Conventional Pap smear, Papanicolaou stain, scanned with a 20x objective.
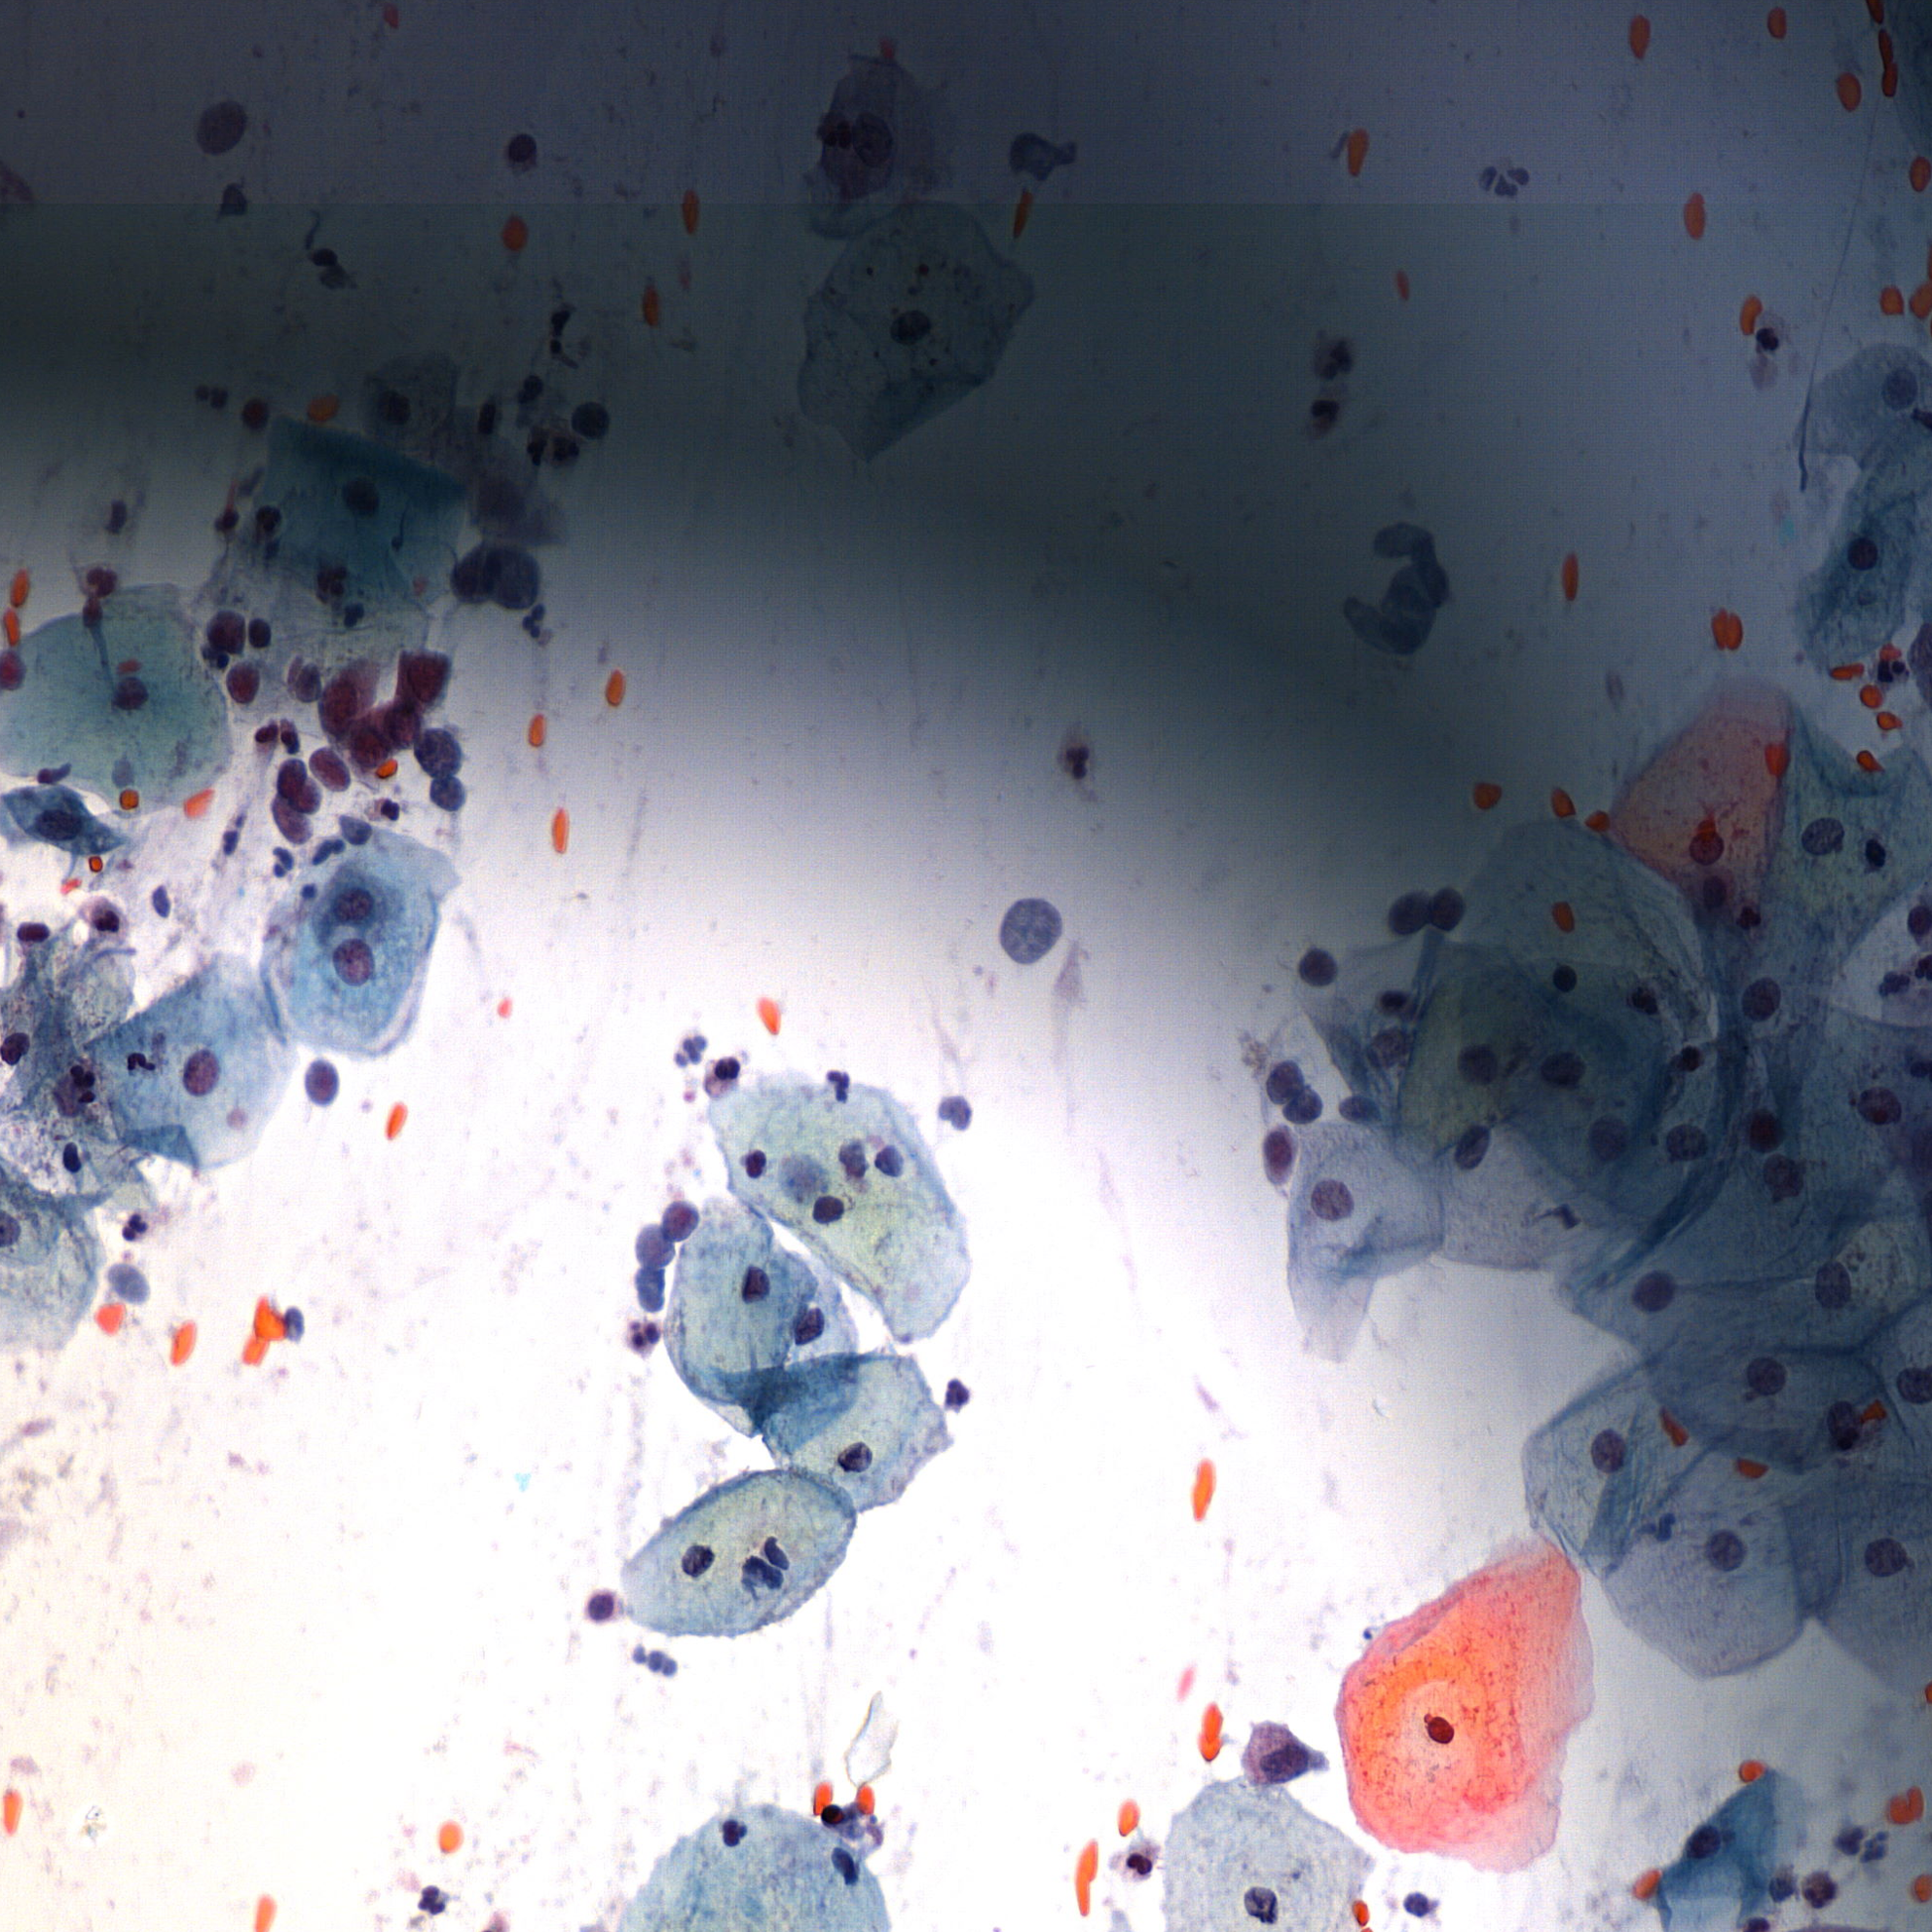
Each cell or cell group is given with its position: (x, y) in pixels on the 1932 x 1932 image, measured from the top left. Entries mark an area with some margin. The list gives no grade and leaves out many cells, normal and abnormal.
1. Normal cells (NILM): (351, 945)
2. Normal cells (NILM): (1372, 1059)
3. Normal cells (NILM): (1362, 1207)
4. Normal cells (NILM): (30, 1217)
5. Normal cells (NILM): (1614, 1278)
6. Normal cells (NILM): (1744, 1435)
7. Normal cells (NILM): (1463, 1728)
8. Normal cells (NILM): (1724, 1863)